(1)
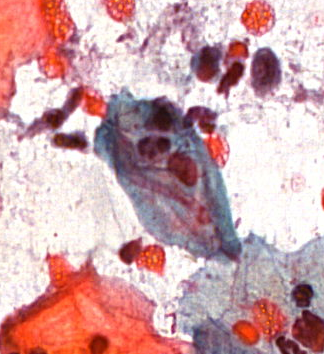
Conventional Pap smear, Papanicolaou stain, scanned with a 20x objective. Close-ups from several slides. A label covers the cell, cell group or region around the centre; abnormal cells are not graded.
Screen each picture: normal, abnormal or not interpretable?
Seen here: negative for intraepithelial lesion or malignancy (NILM).
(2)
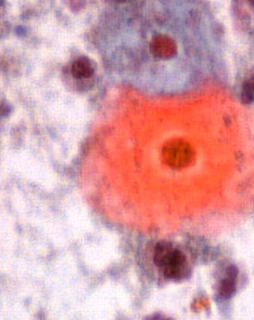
Classified as negative for intraepithelial lesion or malignancy (NILM).
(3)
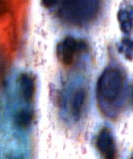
Not interpretable.
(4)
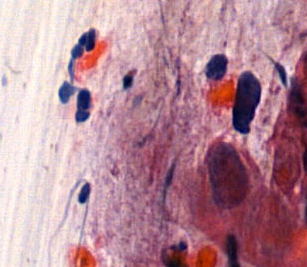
Interpretation: abnormal cells (epithelial cell abnormality).